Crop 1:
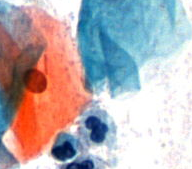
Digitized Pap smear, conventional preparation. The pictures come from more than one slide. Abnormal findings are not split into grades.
Screening result: normal, NILM
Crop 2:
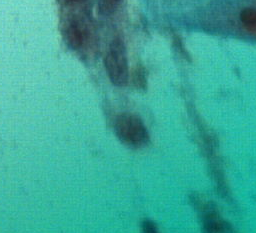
Screening result: not interpretable
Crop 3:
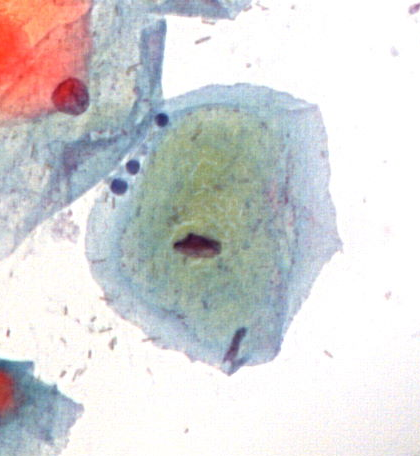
Screening result: normal, NILM
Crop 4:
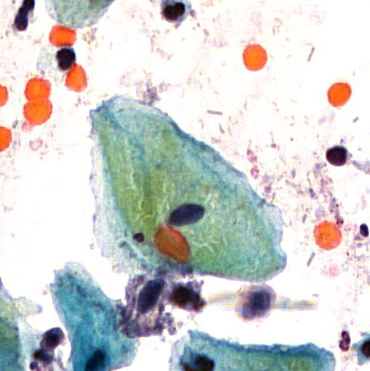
Screening result: normal, NILM
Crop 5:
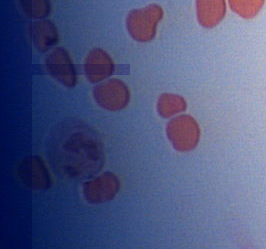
Screening result: not interpretable